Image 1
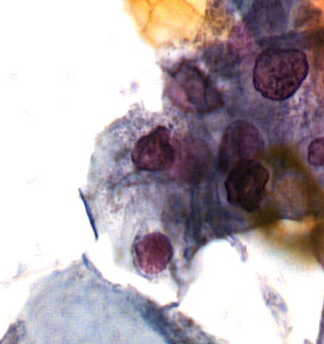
Papanicolaou-stained cervical smear.
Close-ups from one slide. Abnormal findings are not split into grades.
Screening result: epithelial cell abnormality
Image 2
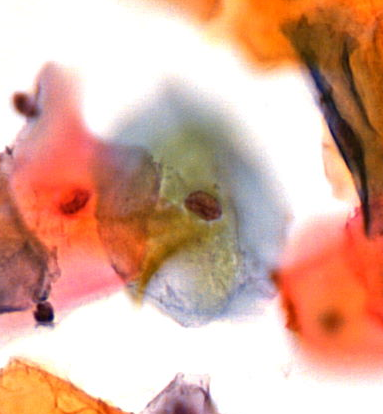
Screening result: no epithelial abnormality (NILM)